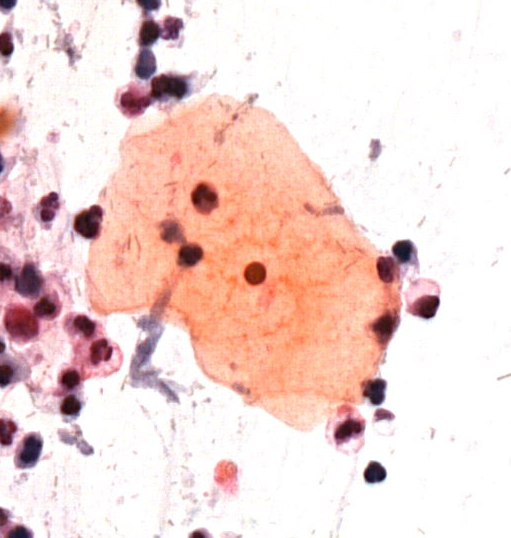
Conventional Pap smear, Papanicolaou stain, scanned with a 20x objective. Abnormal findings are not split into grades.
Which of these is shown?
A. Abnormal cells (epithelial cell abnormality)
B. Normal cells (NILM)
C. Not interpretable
B. Normal cells (NILM)